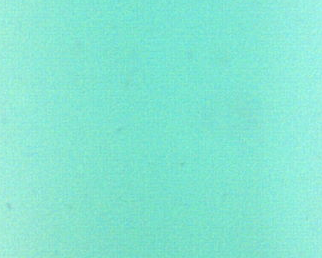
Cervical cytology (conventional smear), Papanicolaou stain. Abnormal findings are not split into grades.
Classified as not suitable for evaluation.